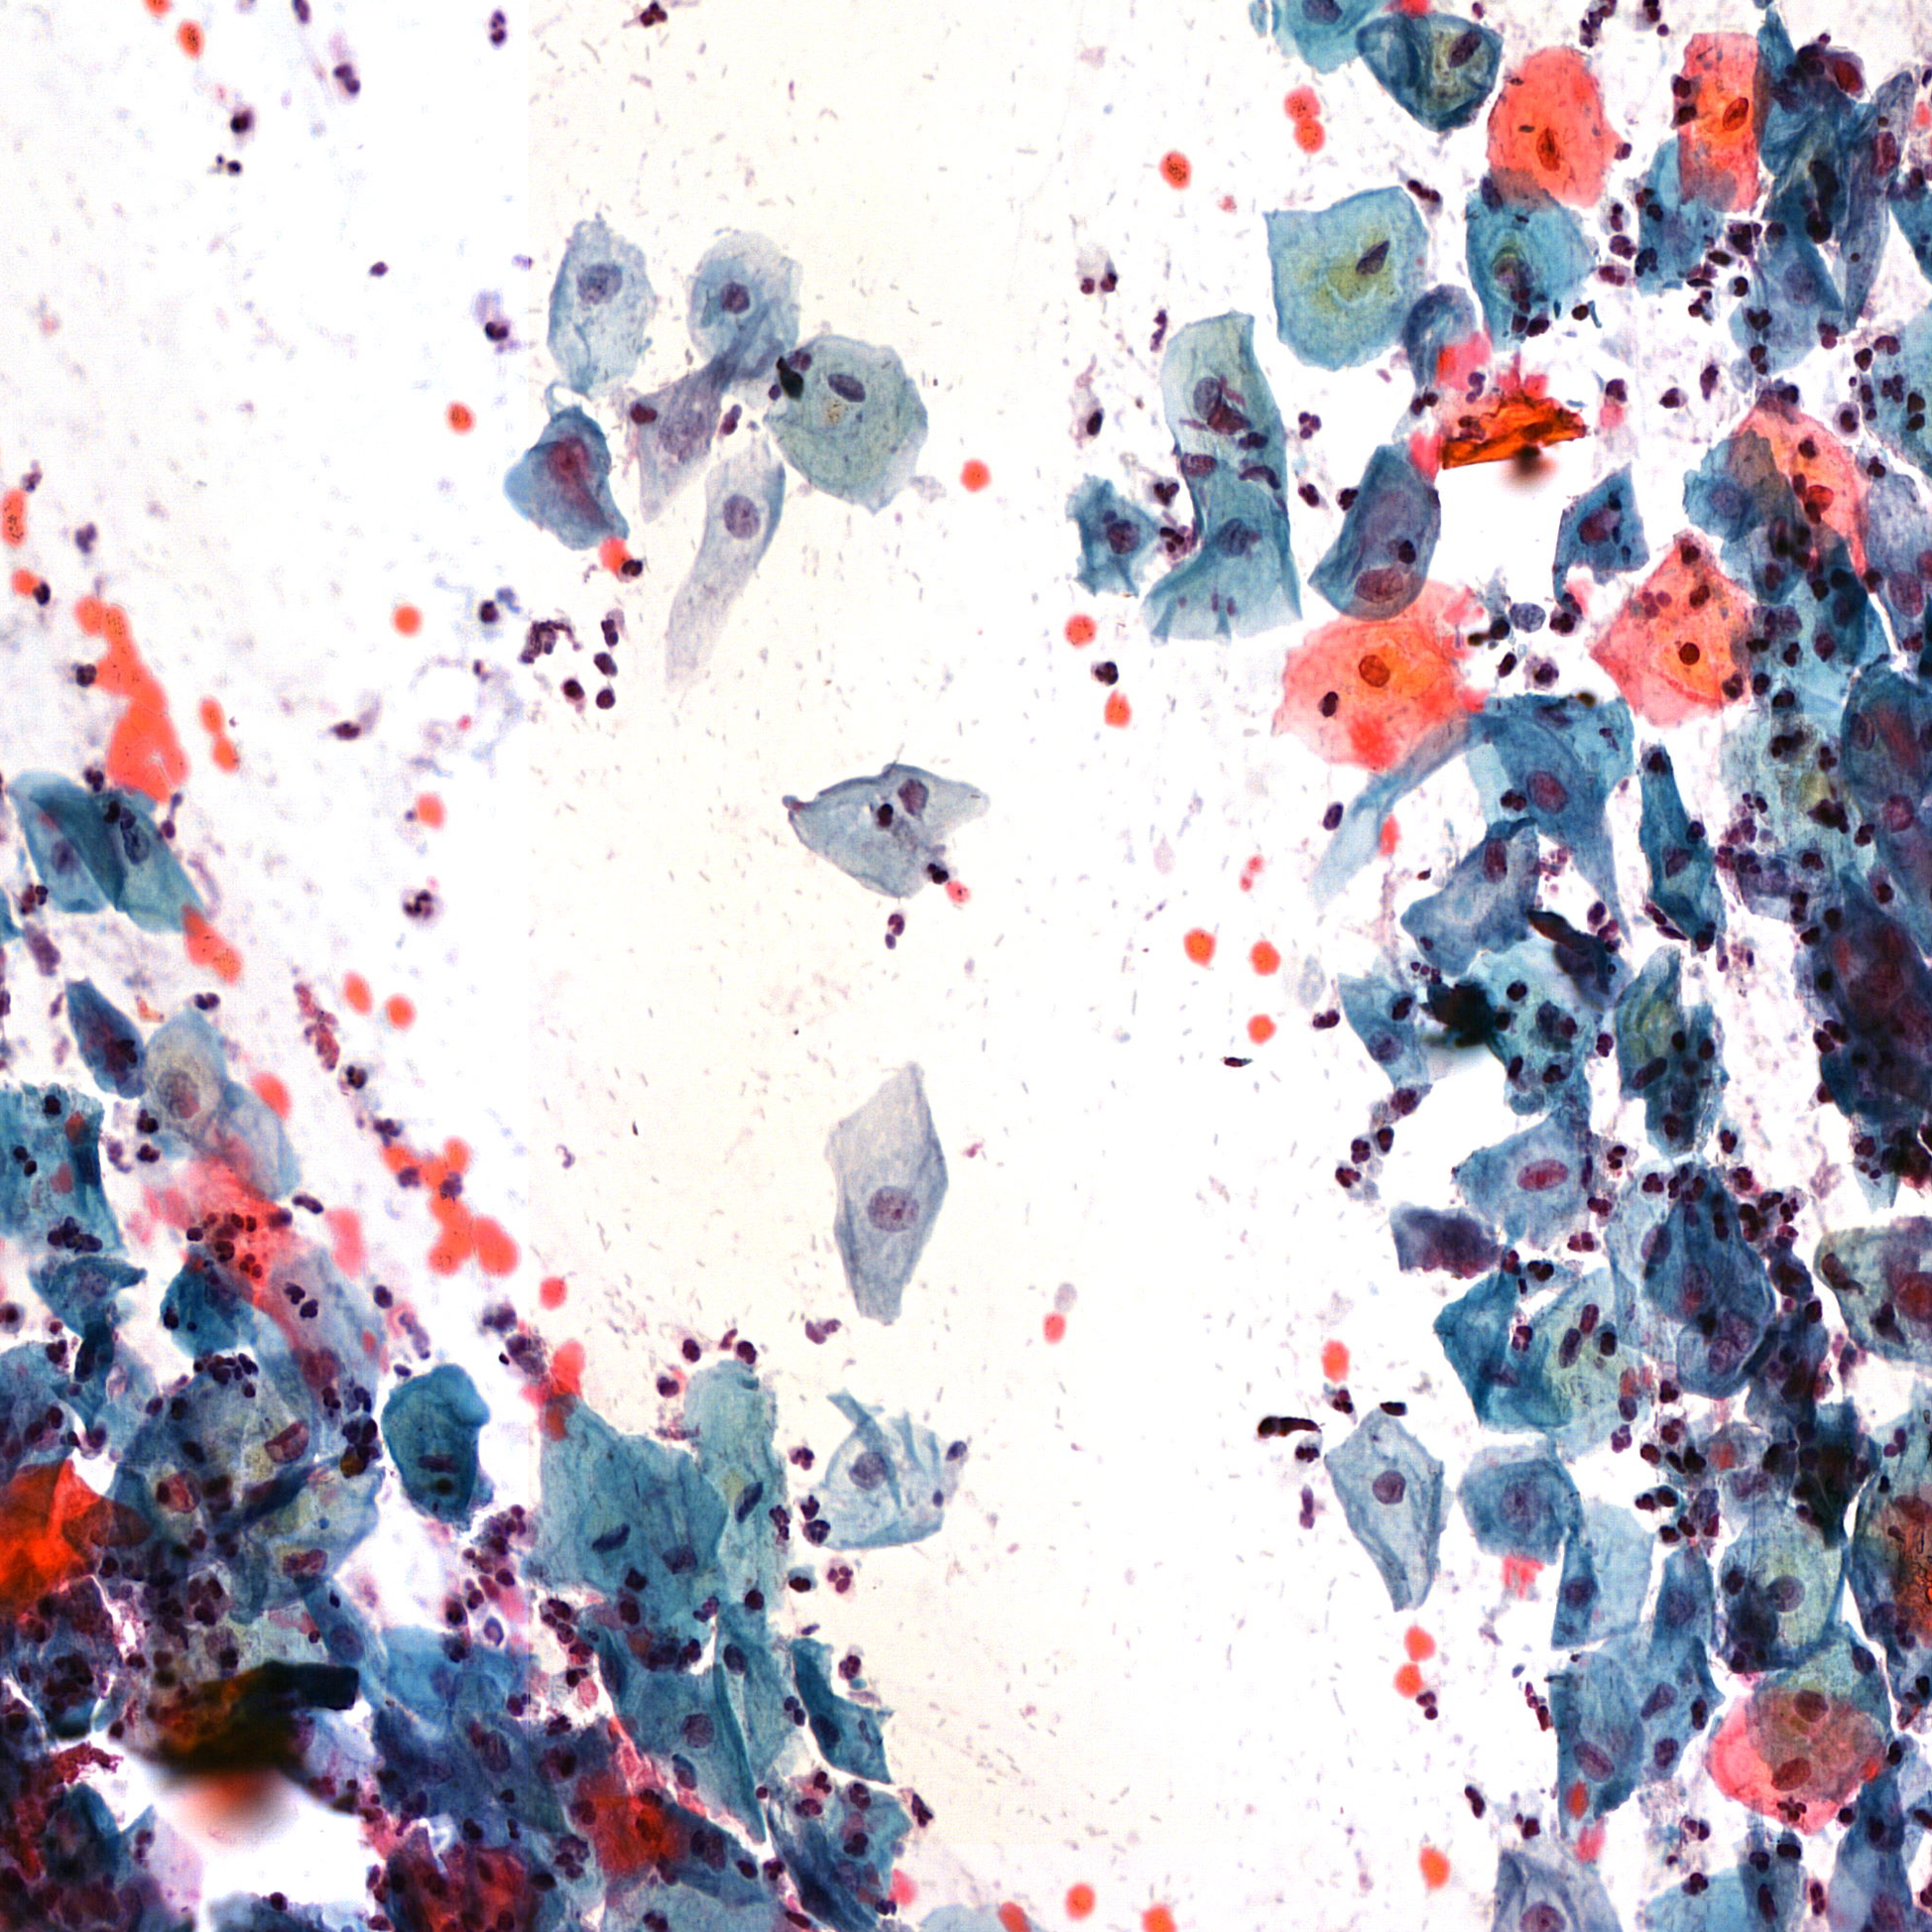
Digitized Pap smear, conventional preparation.
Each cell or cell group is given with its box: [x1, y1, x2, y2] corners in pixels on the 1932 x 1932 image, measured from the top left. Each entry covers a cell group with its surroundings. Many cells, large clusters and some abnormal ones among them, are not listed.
1. Normal cells (NILM): [1185, 0, 1591, 222]
2. Normal cells (NILM): [1601, 318, 1932, 650]
3. Normal cells (NILM): [0, 997, 207, 1399]
4. Epithelial cell abnormality: [1563, 1130, 1859, 1400]
5. Epithelial cell abnormality: [1761, 1137, 1932, 1440]
6. Normal cells (NILM): [298, 1277, 577, 1609]
7. Normal cells (NILM): [0, 1345, 114, 1563]
8. Normal cells (NILM): [749, 1333, 1045, 1637]
9. Normal cells (NILM): [358, 1560, 618, 1810]
10. Normal cells (NILM): [721, 1710, 989, 1932]
11. Normal cells (NILM): [543, 1743, 873, 1932]